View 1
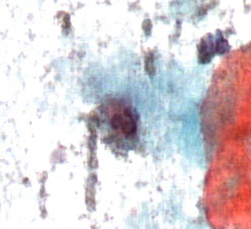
Cervical cytology (conventional smear), Papanicolaou stain.
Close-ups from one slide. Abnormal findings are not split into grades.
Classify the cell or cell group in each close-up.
Not interpretable.
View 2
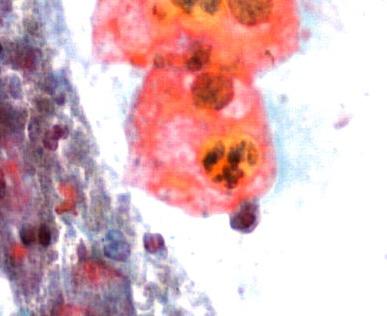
Not interpretable.
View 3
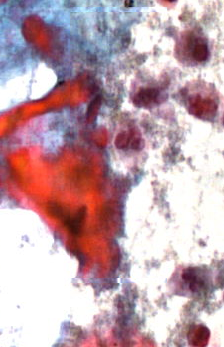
Read as not interpretable.
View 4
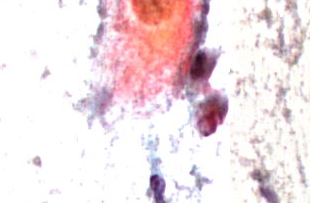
Not interpretable.
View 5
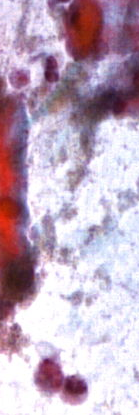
Interpretation: not interpretable.
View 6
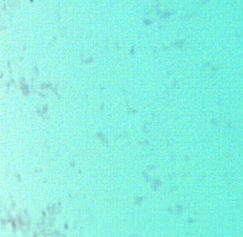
Seen here: not interpretable.